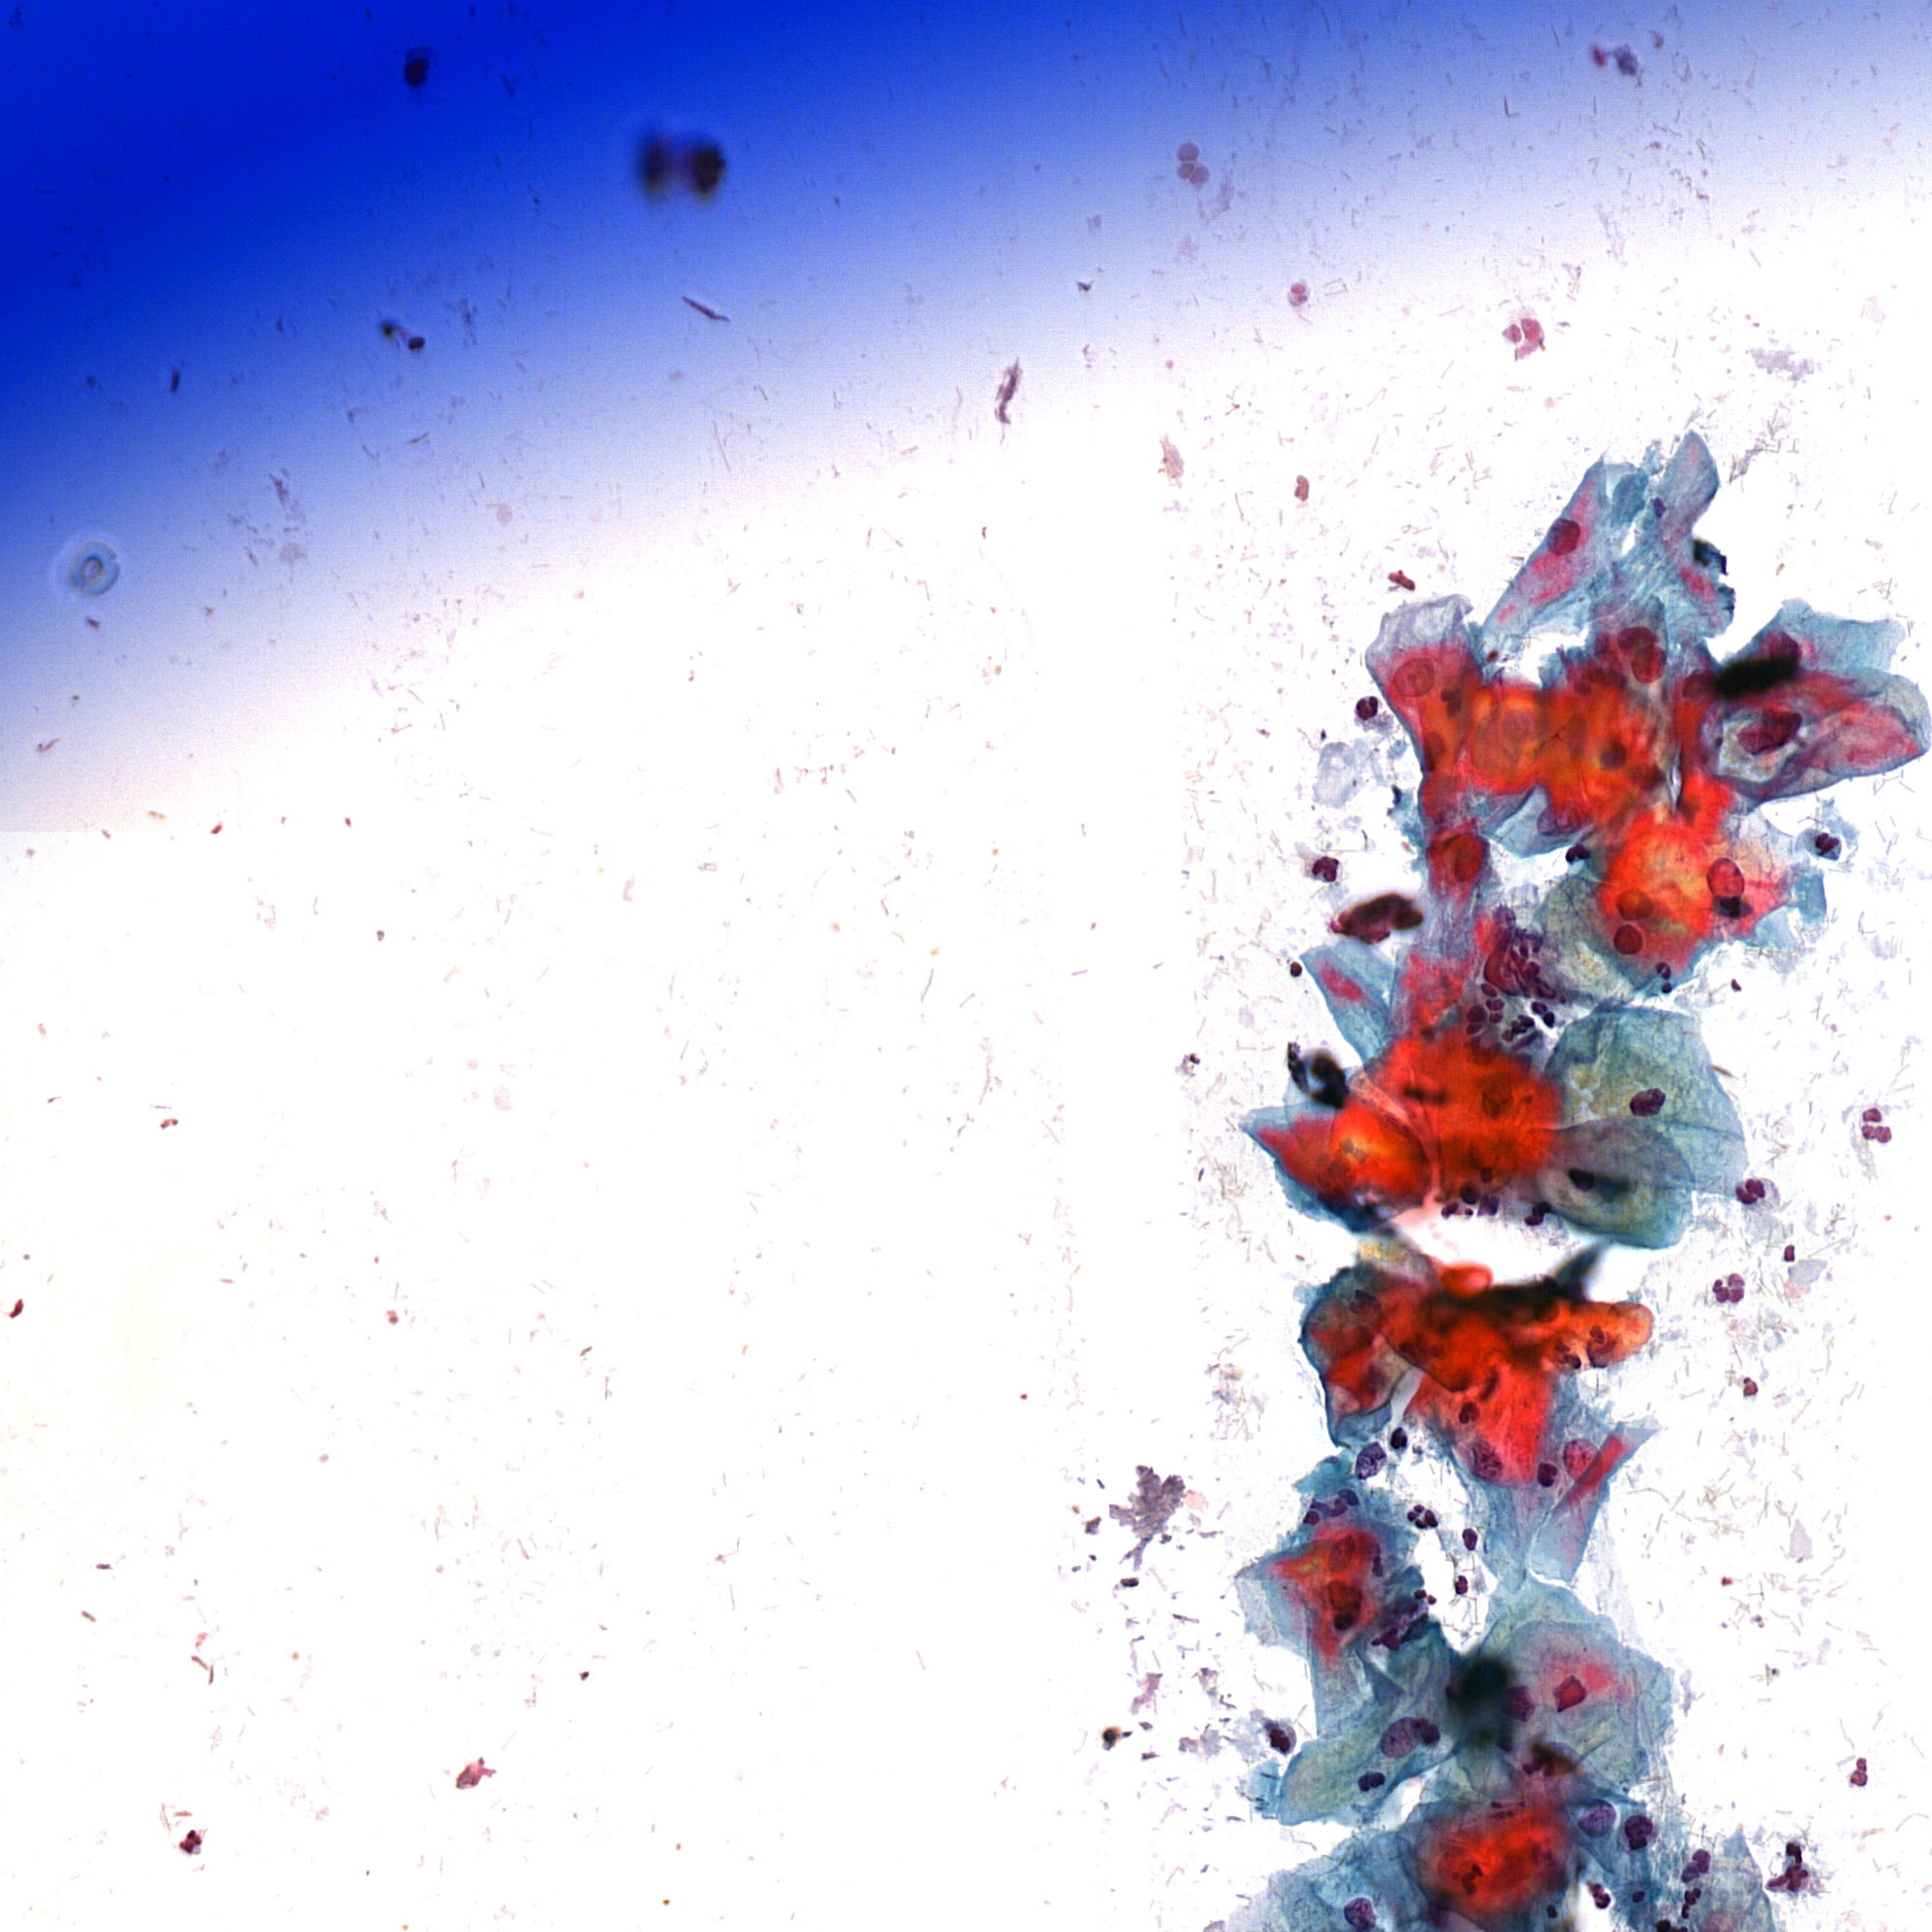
Conventional Pap smear, Papanicolaou stain, scanned with a 20x objective.
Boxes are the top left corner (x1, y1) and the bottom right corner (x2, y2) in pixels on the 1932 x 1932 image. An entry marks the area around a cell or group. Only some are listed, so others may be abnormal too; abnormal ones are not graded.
Normal, NILM at x1=1416, y1=359, x2=1819, y2=747
Abnormal epithelial cells at x1=1601, y1=520, x2=1932, y2=885
Normal, NILM at x1=1437, y1=914, x2=1836, y2=1335